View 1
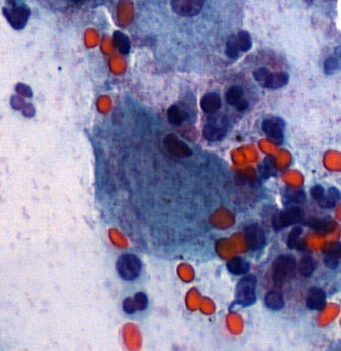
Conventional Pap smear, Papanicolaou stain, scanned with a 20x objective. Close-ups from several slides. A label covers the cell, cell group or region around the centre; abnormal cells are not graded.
Screening result: no epithelial abnormality (NILM)
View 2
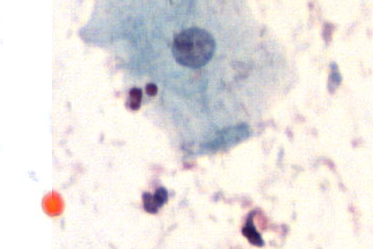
Screening result: no epithelial abnormality (NILM)
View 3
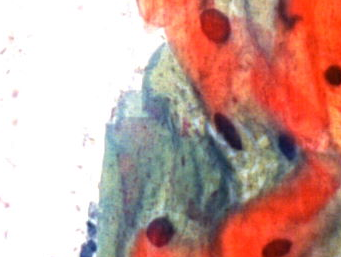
Screening result: no epithelial abnormality (NILM)